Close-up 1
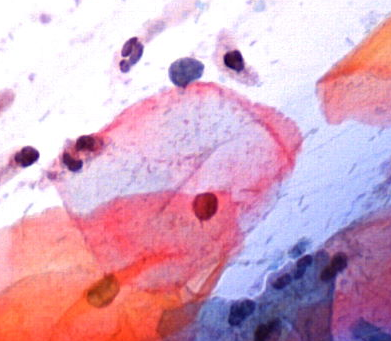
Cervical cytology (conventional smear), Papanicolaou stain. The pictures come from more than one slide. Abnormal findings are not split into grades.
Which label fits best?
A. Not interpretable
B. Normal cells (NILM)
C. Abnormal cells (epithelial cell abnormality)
B. Normal cells (NILM)
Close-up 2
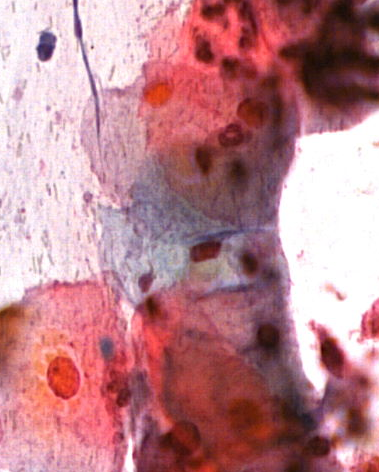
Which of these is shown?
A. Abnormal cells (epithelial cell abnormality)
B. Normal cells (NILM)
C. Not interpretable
B. Normal cells (NILM)
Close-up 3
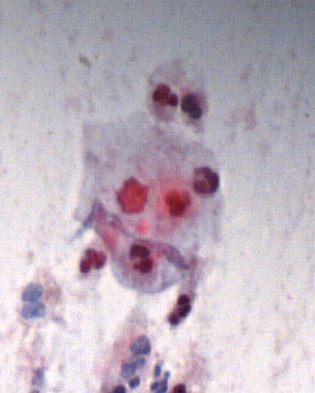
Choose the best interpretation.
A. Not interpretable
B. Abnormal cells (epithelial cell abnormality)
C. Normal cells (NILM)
C. Normal cells (NILM)